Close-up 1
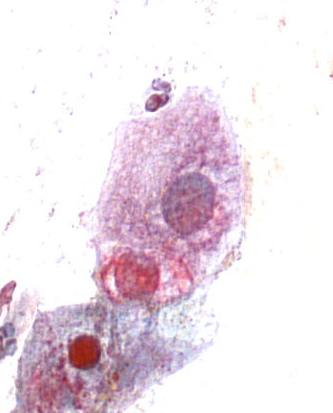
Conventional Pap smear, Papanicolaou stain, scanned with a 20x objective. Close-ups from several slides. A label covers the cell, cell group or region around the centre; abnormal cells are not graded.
Screening result: abnormal cells (epithelial cell abnormality)
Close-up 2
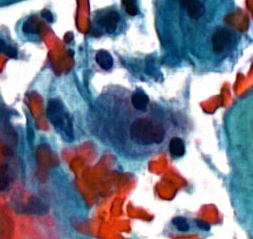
Screening result: abnormal cells (epithelial cell abnormality)
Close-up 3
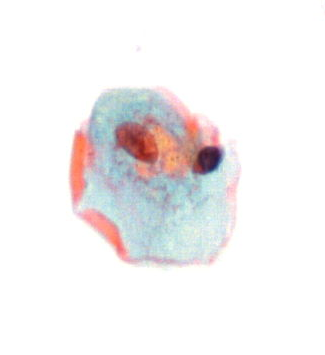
Screening result: no epithelial abnormality (NILM)
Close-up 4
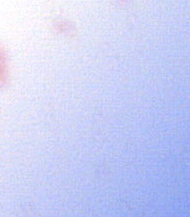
Screening result: not suitable for evaluation
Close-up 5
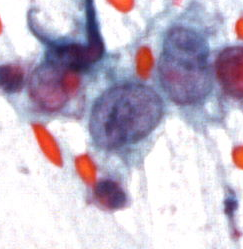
Screening result: abnormal cells (epithelial cell abnormality)